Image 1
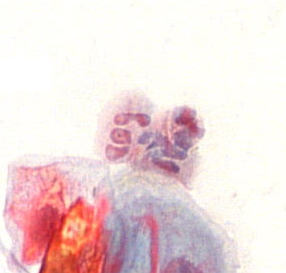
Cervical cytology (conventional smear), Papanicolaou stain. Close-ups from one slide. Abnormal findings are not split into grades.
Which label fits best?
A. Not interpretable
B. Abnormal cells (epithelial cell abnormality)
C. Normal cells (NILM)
A. Not interpretable
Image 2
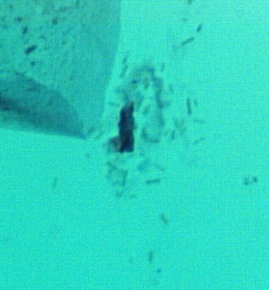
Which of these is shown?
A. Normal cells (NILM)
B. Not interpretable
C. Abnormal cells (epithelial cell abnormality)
B. Not interpretable